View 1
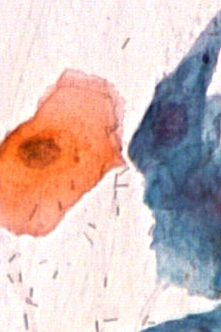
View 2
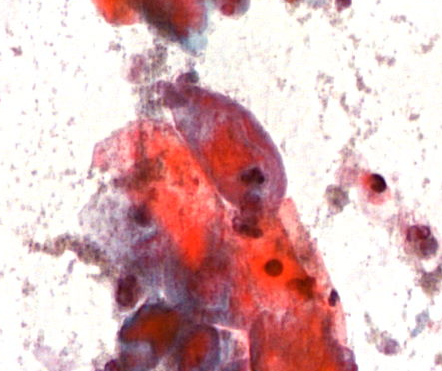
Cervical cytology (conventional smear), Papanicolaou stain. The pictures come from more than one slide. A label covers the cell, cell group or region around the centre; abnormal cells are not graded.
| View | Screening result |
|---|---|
| 1 | negative for intraepithelial lesion or malignancy (NILM) |
| 2 | negative for intraepithelial lesion or malignancy (NILM) |